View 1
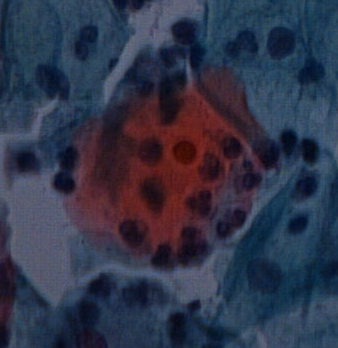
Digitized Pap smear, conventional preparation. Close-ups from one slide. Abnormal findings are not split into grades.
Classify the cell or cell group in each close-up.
Negative for intraepithelial lesion or malignancy (NILM).
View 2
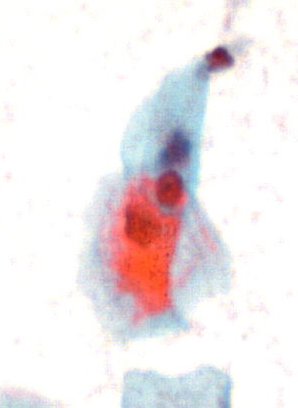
Negative for intraepithelial lesion or malignancy (NILM).
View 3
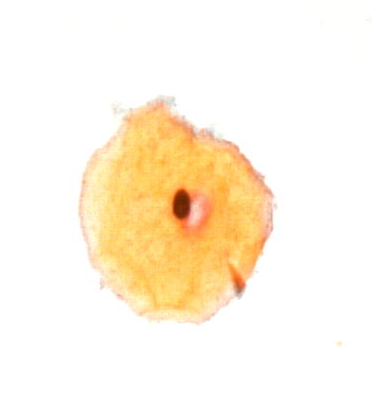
Interpretation: negative for intraepithelial lesion or malignancy (NILM).